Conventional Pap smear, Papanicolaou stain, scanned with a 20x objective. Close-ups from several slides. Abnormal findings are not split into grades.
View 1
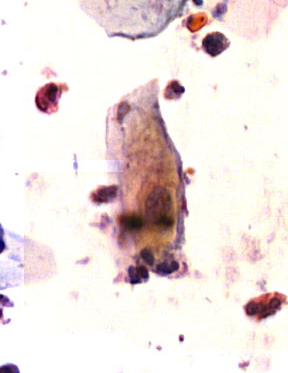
Screening result: normal cells (NILM)
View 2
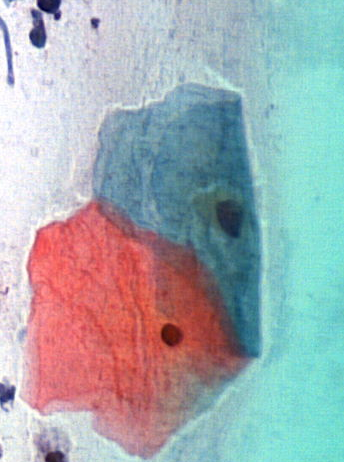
Screening result: normal cells (NILM)
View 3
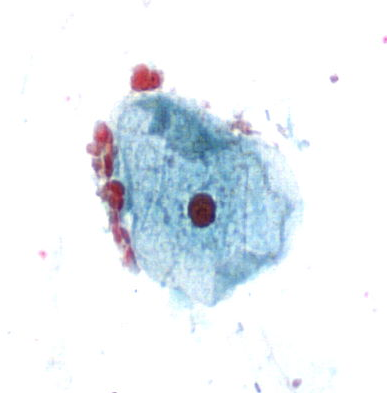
Screening result: normal cells (NILM)